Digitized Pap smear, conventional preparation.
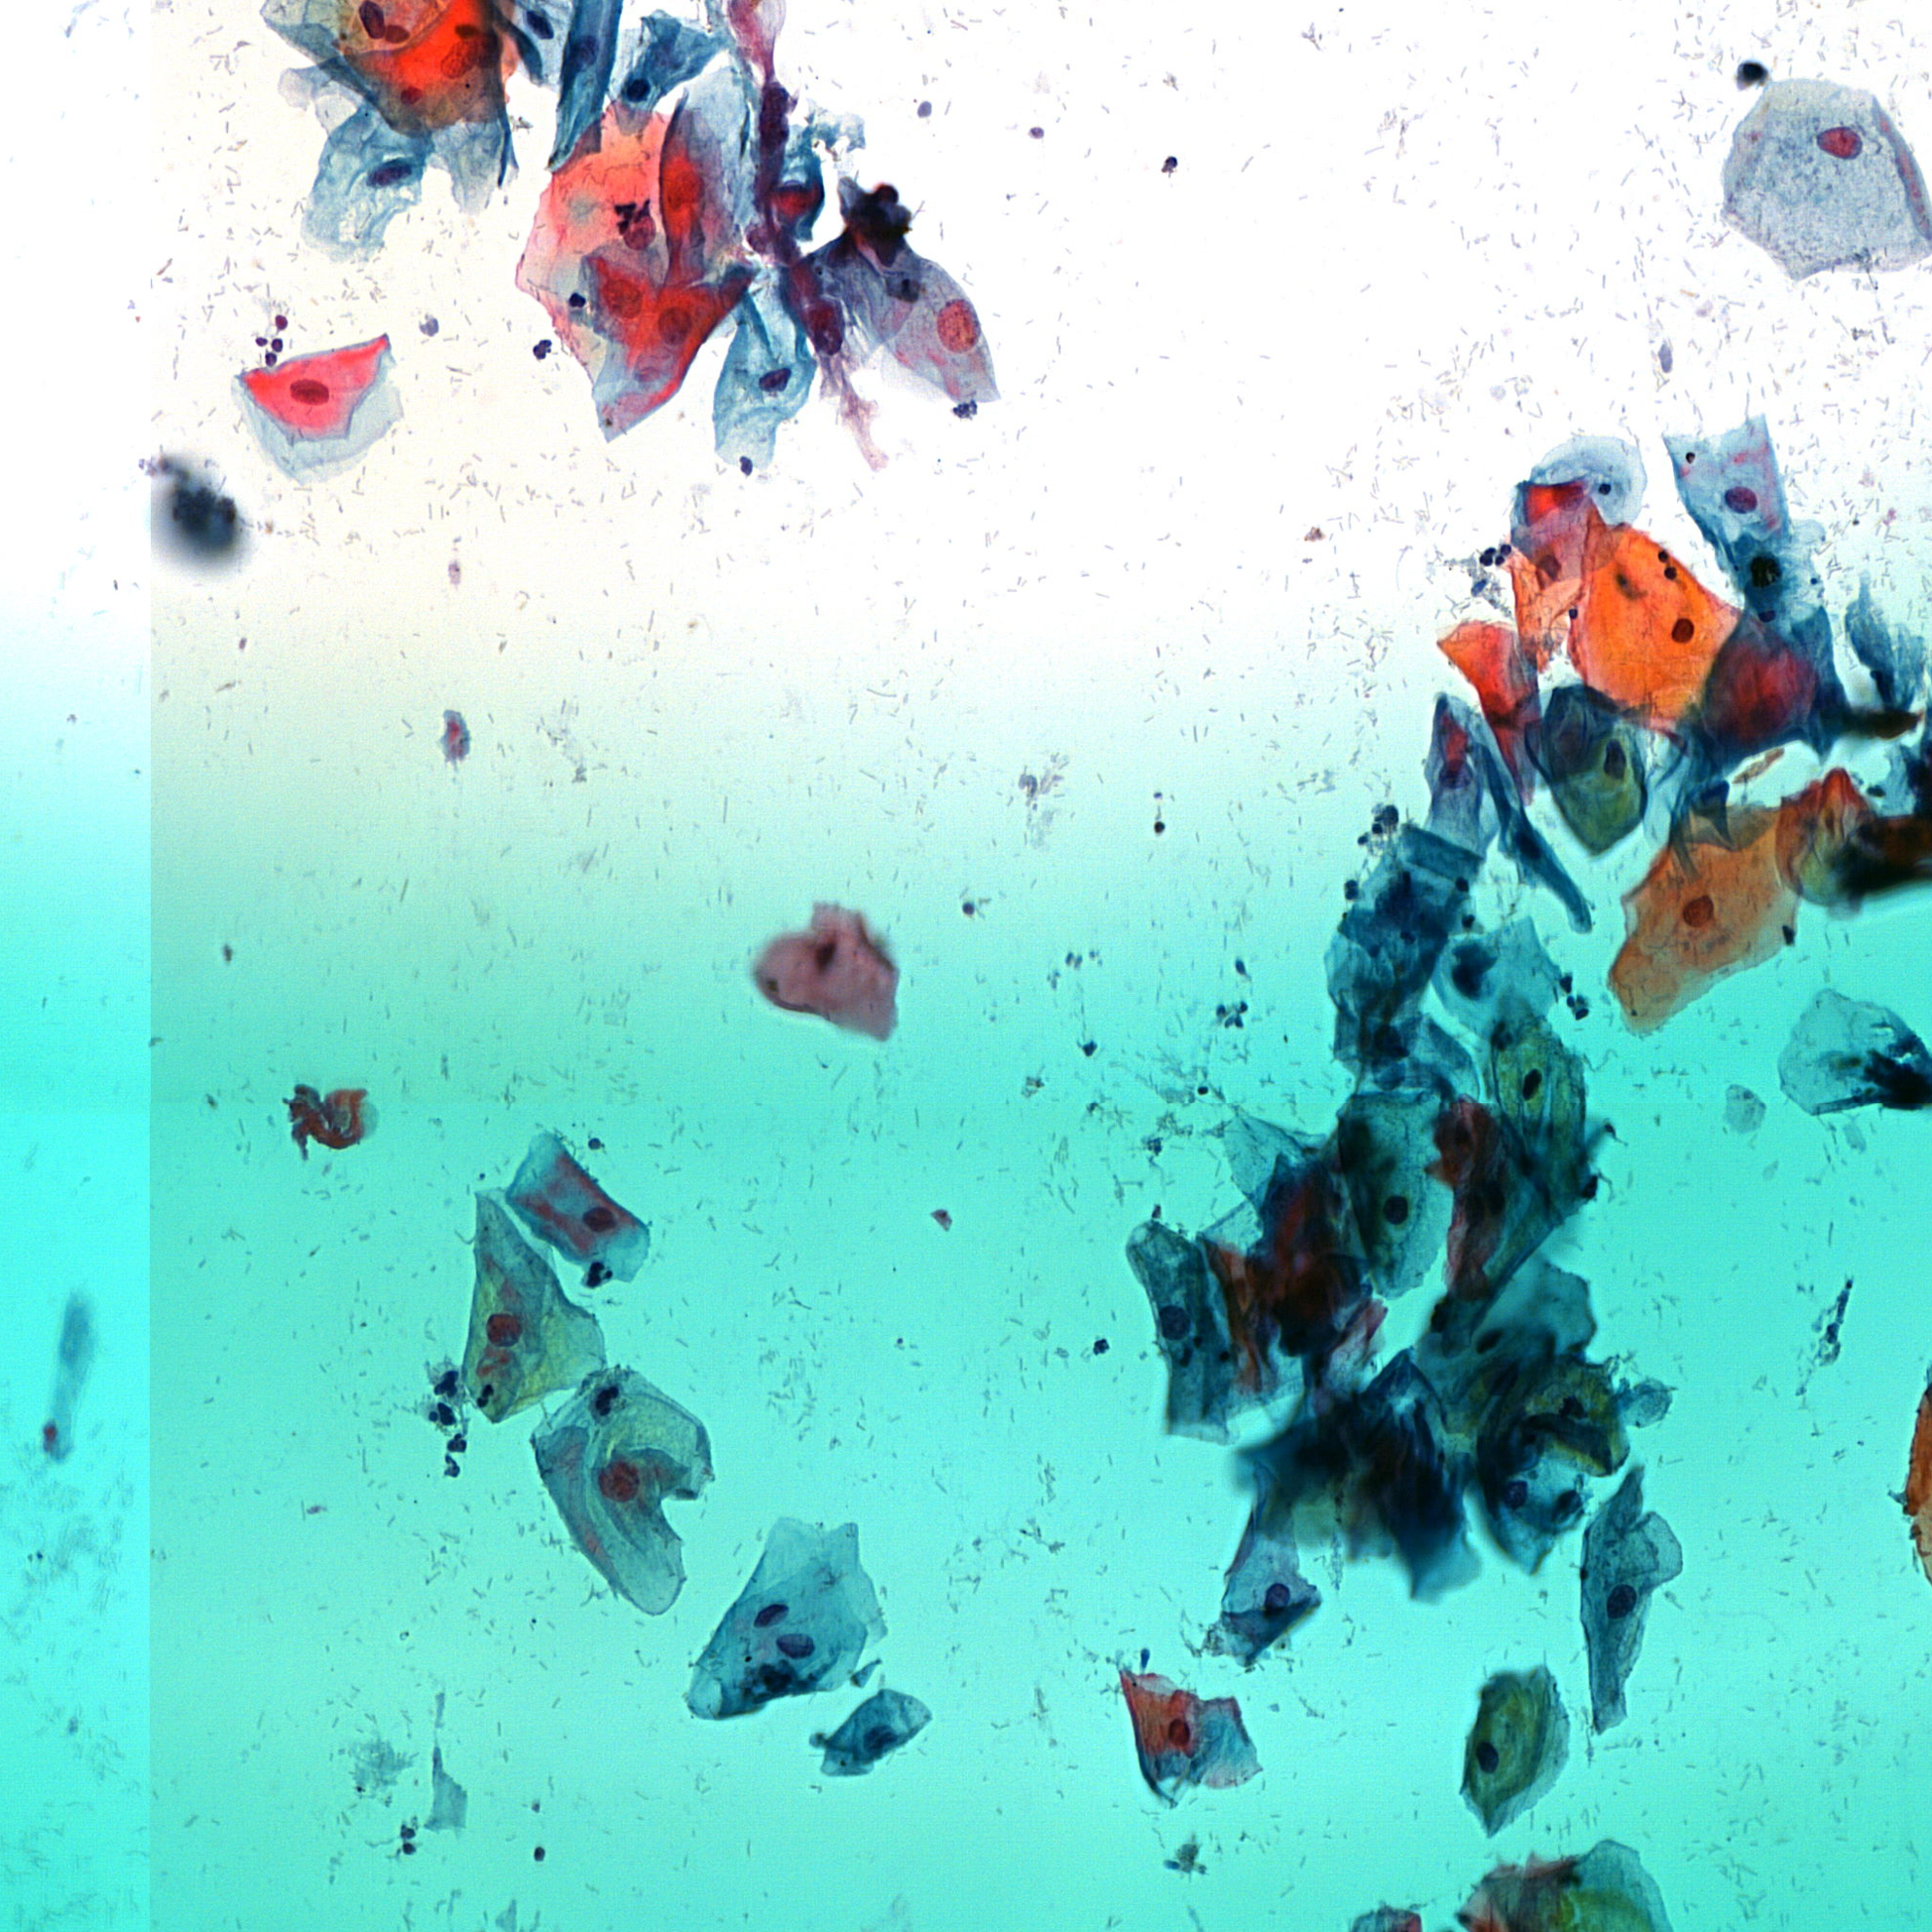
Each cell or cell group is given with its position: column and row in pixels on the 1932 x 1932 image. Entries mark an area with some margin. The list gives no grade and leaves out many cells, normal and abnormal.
Normal cells (NILM) at column 350, row 34
Normal cells (NILM) at column 621, row 312
Epithelial cell abnormality at column 909, row 318
Normal cells (NILM) at column 353, row 402
Normal cells (NILM) at column 1575, row 508
Normal cells (NILM) at column 1743, row 512